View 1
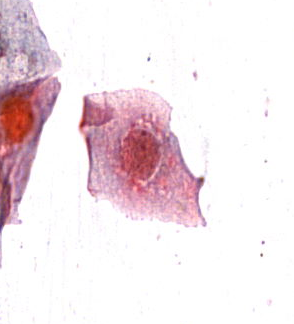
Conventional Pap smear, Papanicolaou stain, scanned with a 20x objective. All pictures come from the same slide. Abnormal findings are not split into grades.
Screening result: abnormal epithelial cells
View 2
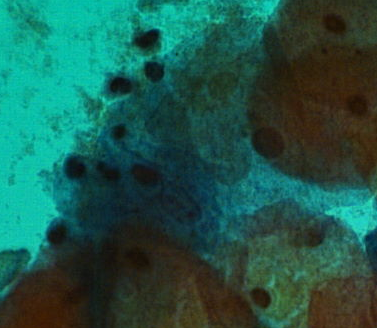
Screening result: normal cells (NILM)
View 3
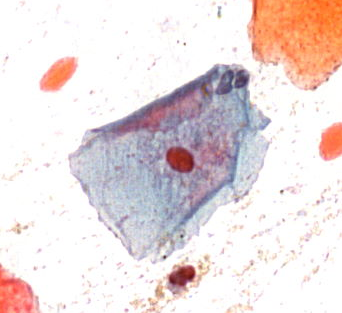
Screening result: normal cells (NILM)
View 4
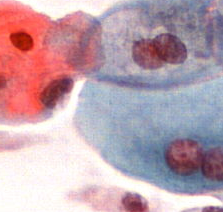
Screening result: abnormal epithelial cells
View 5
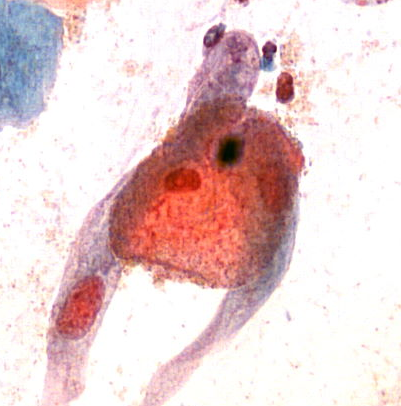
Screening result: abnormal epithelial cells
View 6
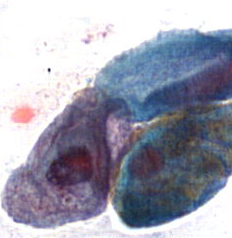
Screening result: abnormal epithelial cells
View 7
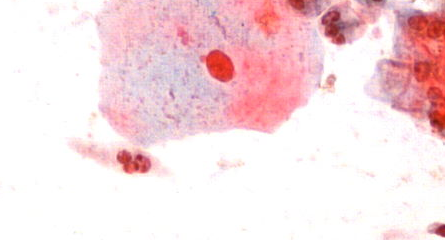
Screening result: normal cells (NILM)
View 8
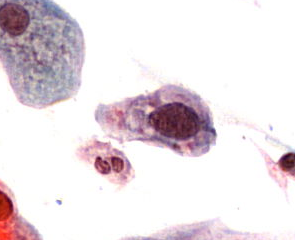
Screening result: abnormal epithelial cells